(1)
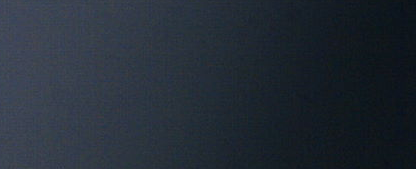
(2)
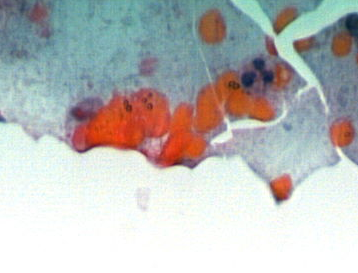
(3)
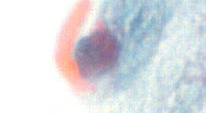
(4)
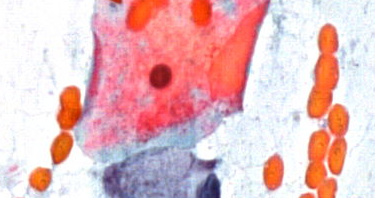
Papanicolaou-stained cervical smear.
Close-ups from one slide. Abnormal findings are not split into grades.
Image 1: unsuitable for assessment
Image 2: unsuitable for assessment
Image 3: negative for intraepithelial lesion or malignancy (NILM)
Image 4: negative for intraepithelial lesion or malignancy (NILM)